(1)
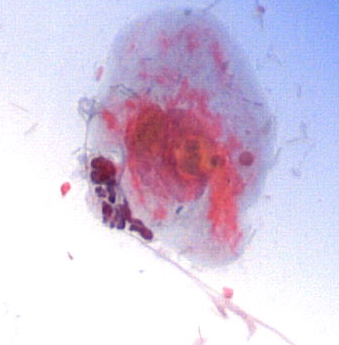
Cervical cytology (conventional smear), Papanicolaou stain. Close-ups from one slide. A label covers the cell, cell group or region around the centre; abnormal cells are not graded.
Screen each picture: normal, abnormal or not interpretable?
Classified as abnormal epithelial cells.
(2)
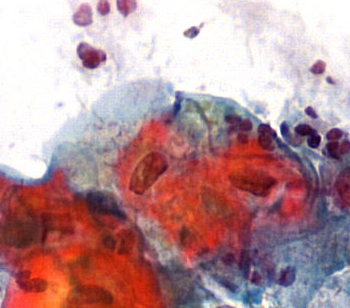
Interpretation: negative for intraepithelial lesion or malignancy (NILM).
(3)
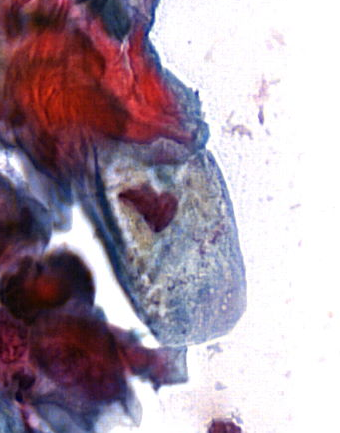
Seen here: negative for intraepithelial lesion or malignancy (NILM).
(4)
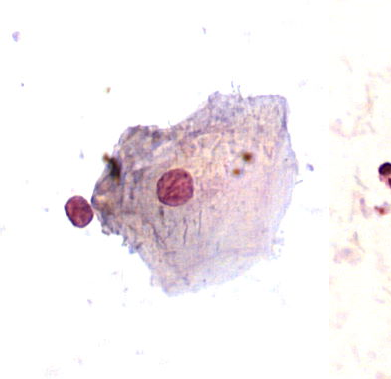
Seen here: negative for intraepithelial lesion or malignancy (NILM).
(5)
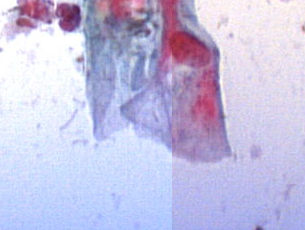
Seen here: negative for intraepithelial lesion or malignancy (NILM).